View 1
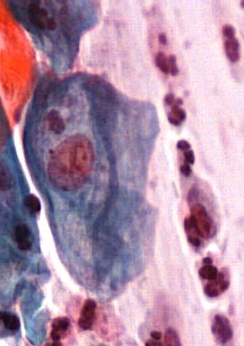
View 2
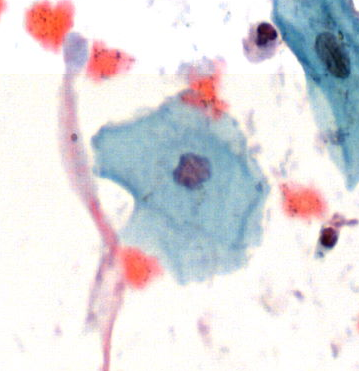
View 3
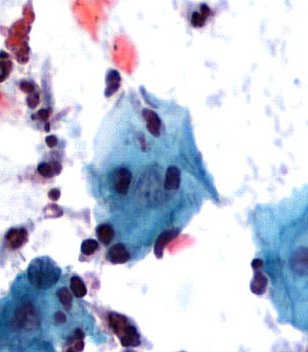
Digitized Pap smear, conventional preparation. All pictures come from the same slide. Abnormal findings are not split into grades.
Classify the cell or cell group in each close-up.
View 1: normal cells (NILM)
View 2: normal cells (NILM)
View 3: normal cells (NILM)